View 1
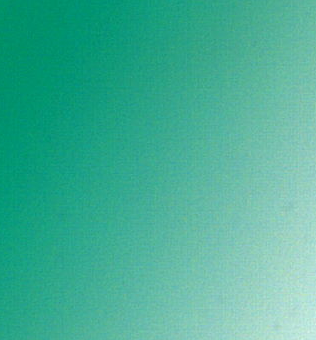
Digitized Pap smear, conventional preparation.
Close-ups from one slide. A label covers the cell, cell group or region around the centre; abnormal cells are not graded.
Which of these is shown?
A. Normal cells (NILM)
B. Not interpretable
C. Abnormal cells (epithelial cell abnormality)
B. Not interpretable
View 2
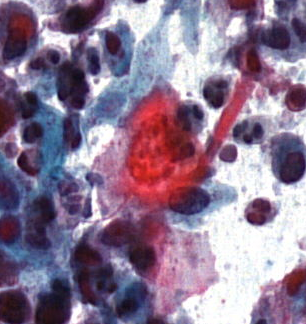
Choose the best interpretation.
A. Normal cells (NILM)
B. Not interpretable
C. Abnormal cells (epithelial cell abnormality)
C. Abnormal cells (epithelial cell abnormality)